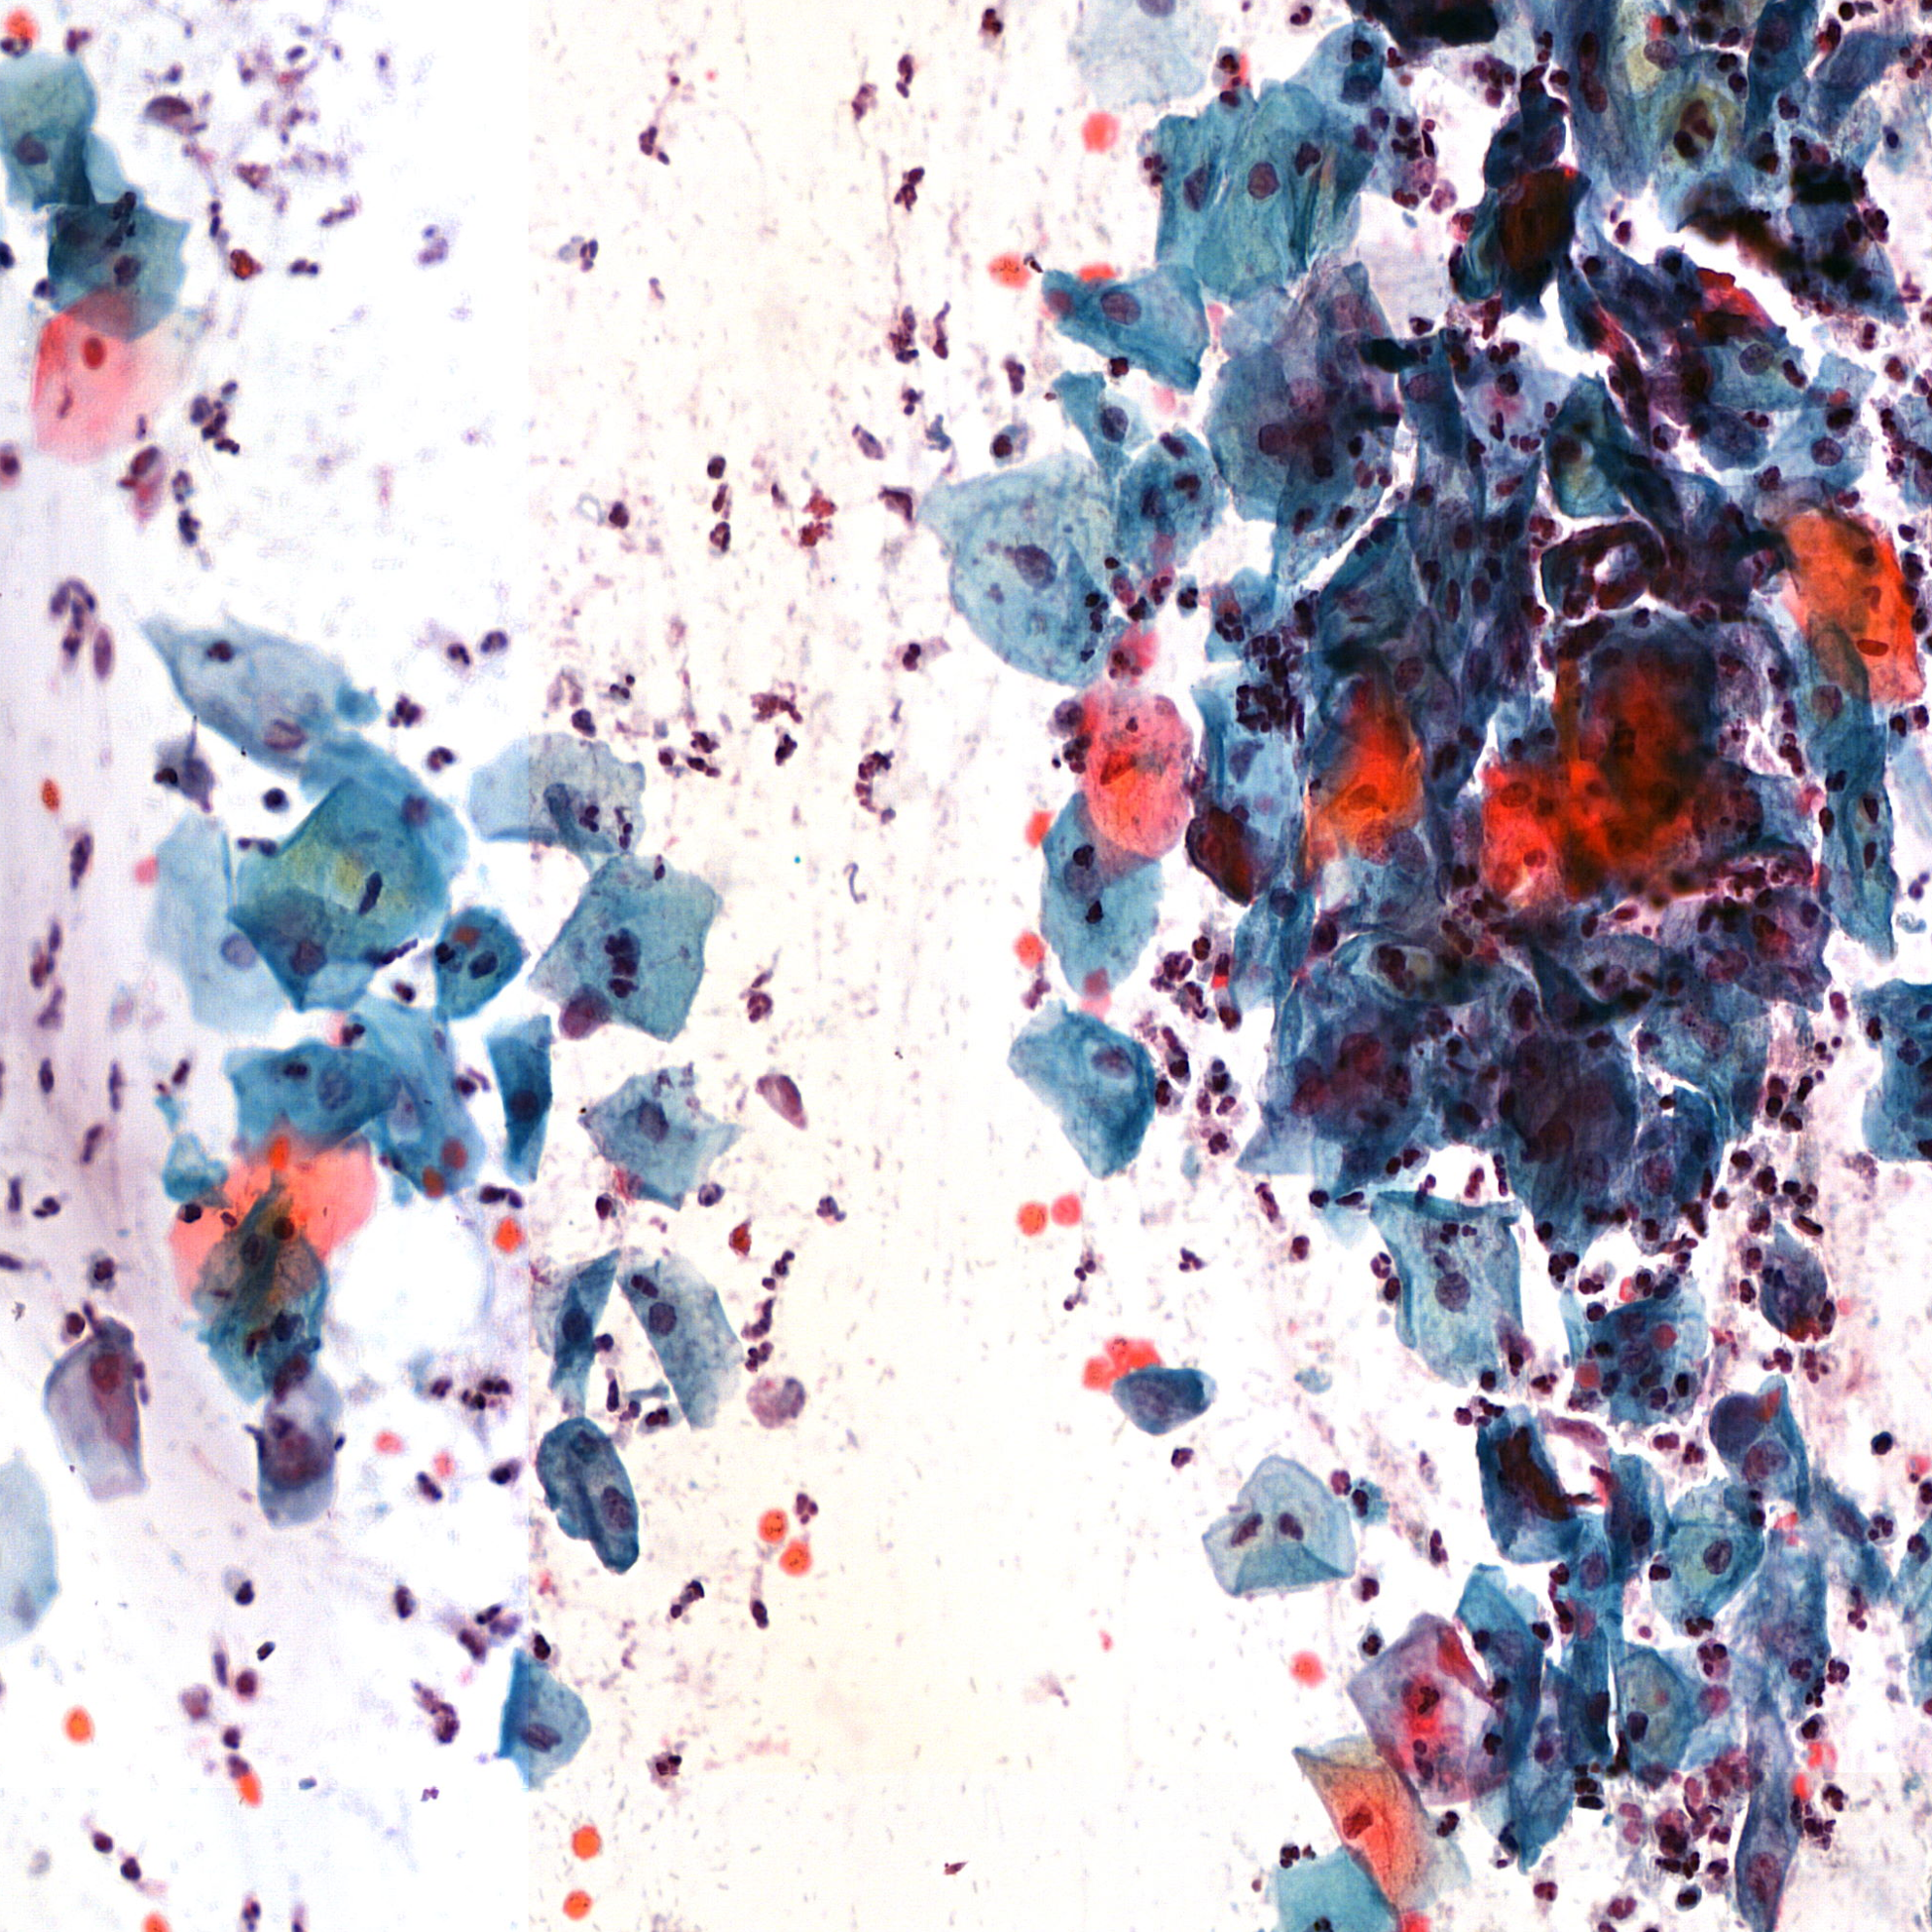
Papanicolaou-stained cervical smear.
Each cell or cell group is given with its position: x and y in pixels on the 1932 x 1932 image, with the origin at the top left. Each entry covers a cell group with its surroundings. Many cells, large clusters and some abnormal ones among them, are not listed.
No epithelial abnormality (NILM): x=1303, y=418; x=1060, y=568; x=485, y=931; x=1088, y=1089; x=354, y=1098; x=655, y=1141; x=1451, y=1285; x=73, y=1415; x=592, y=1497; x=1281, y=1528; x=1350, y=1897